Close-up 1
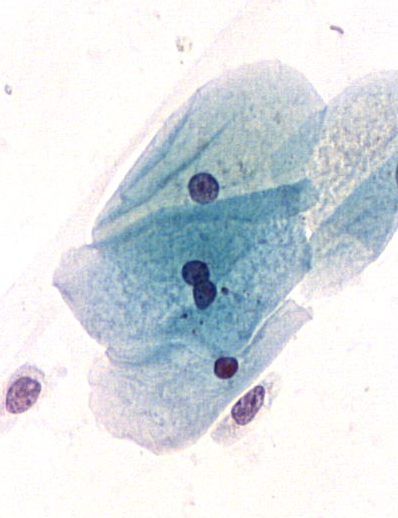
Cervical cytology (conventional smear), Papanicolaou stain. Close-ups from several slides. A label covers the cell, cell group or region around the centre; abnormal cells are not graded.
Interpretation: normal cells (NILM).
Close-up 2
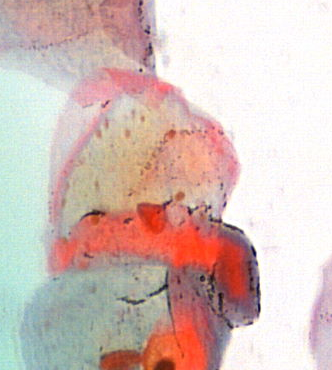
Not interpretable.
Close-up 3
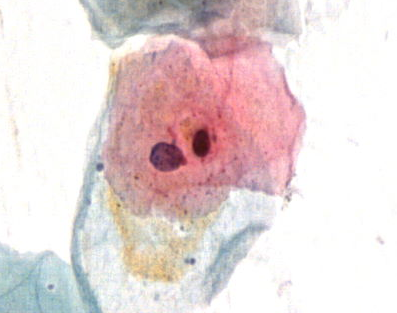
Interpretation: normal cells (NILM).
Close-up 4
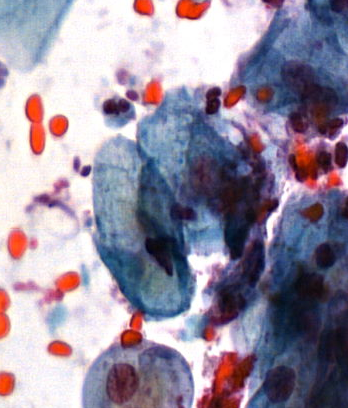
Read as abnormal cells (epithelial cell abnormality).